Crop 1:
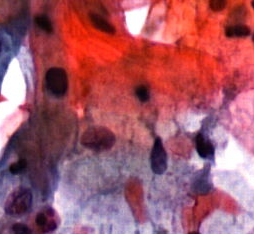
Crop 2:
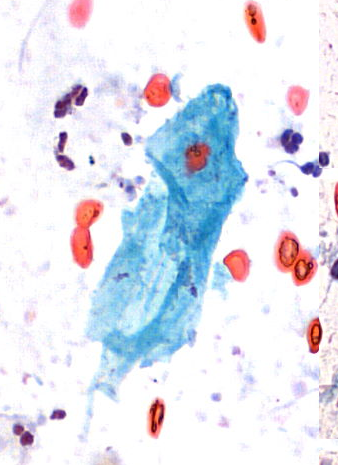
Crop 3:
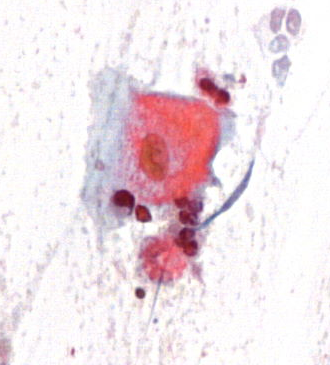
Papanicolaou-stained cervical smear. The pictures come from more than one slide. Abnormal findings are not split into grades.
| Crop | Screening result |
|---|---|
| 1 | normal, NILM |
| 2 | normal, NILM |
| 3 | not interpretable |